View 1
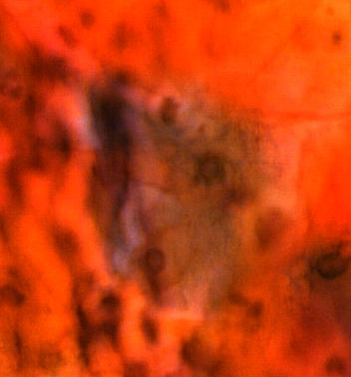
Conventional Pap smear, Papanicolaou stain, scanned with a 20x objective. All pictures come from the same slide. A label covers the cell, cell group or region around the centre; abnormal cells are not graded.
Screening result: not interpretable
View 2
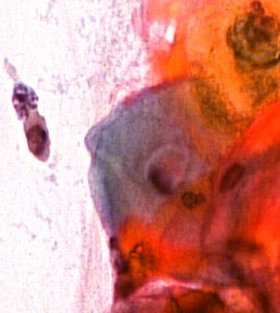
Screening result: no epithelial abnormality (NILM)
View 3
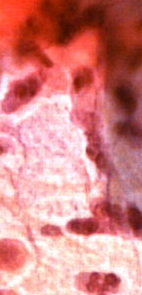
Screening result: not interpretable
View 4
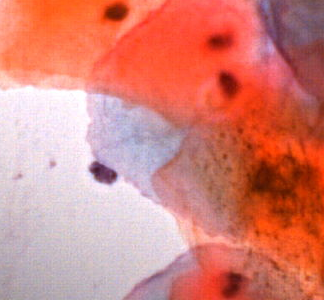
Screening result: not interpretable
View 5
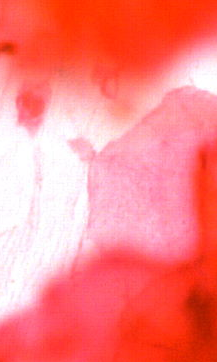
Screening result: not interpretable
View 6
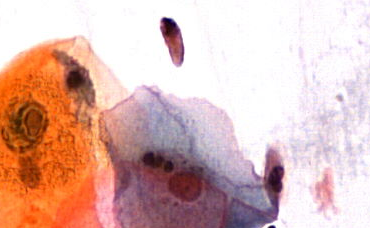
Screening result: no epithelial abnormality (NILM)